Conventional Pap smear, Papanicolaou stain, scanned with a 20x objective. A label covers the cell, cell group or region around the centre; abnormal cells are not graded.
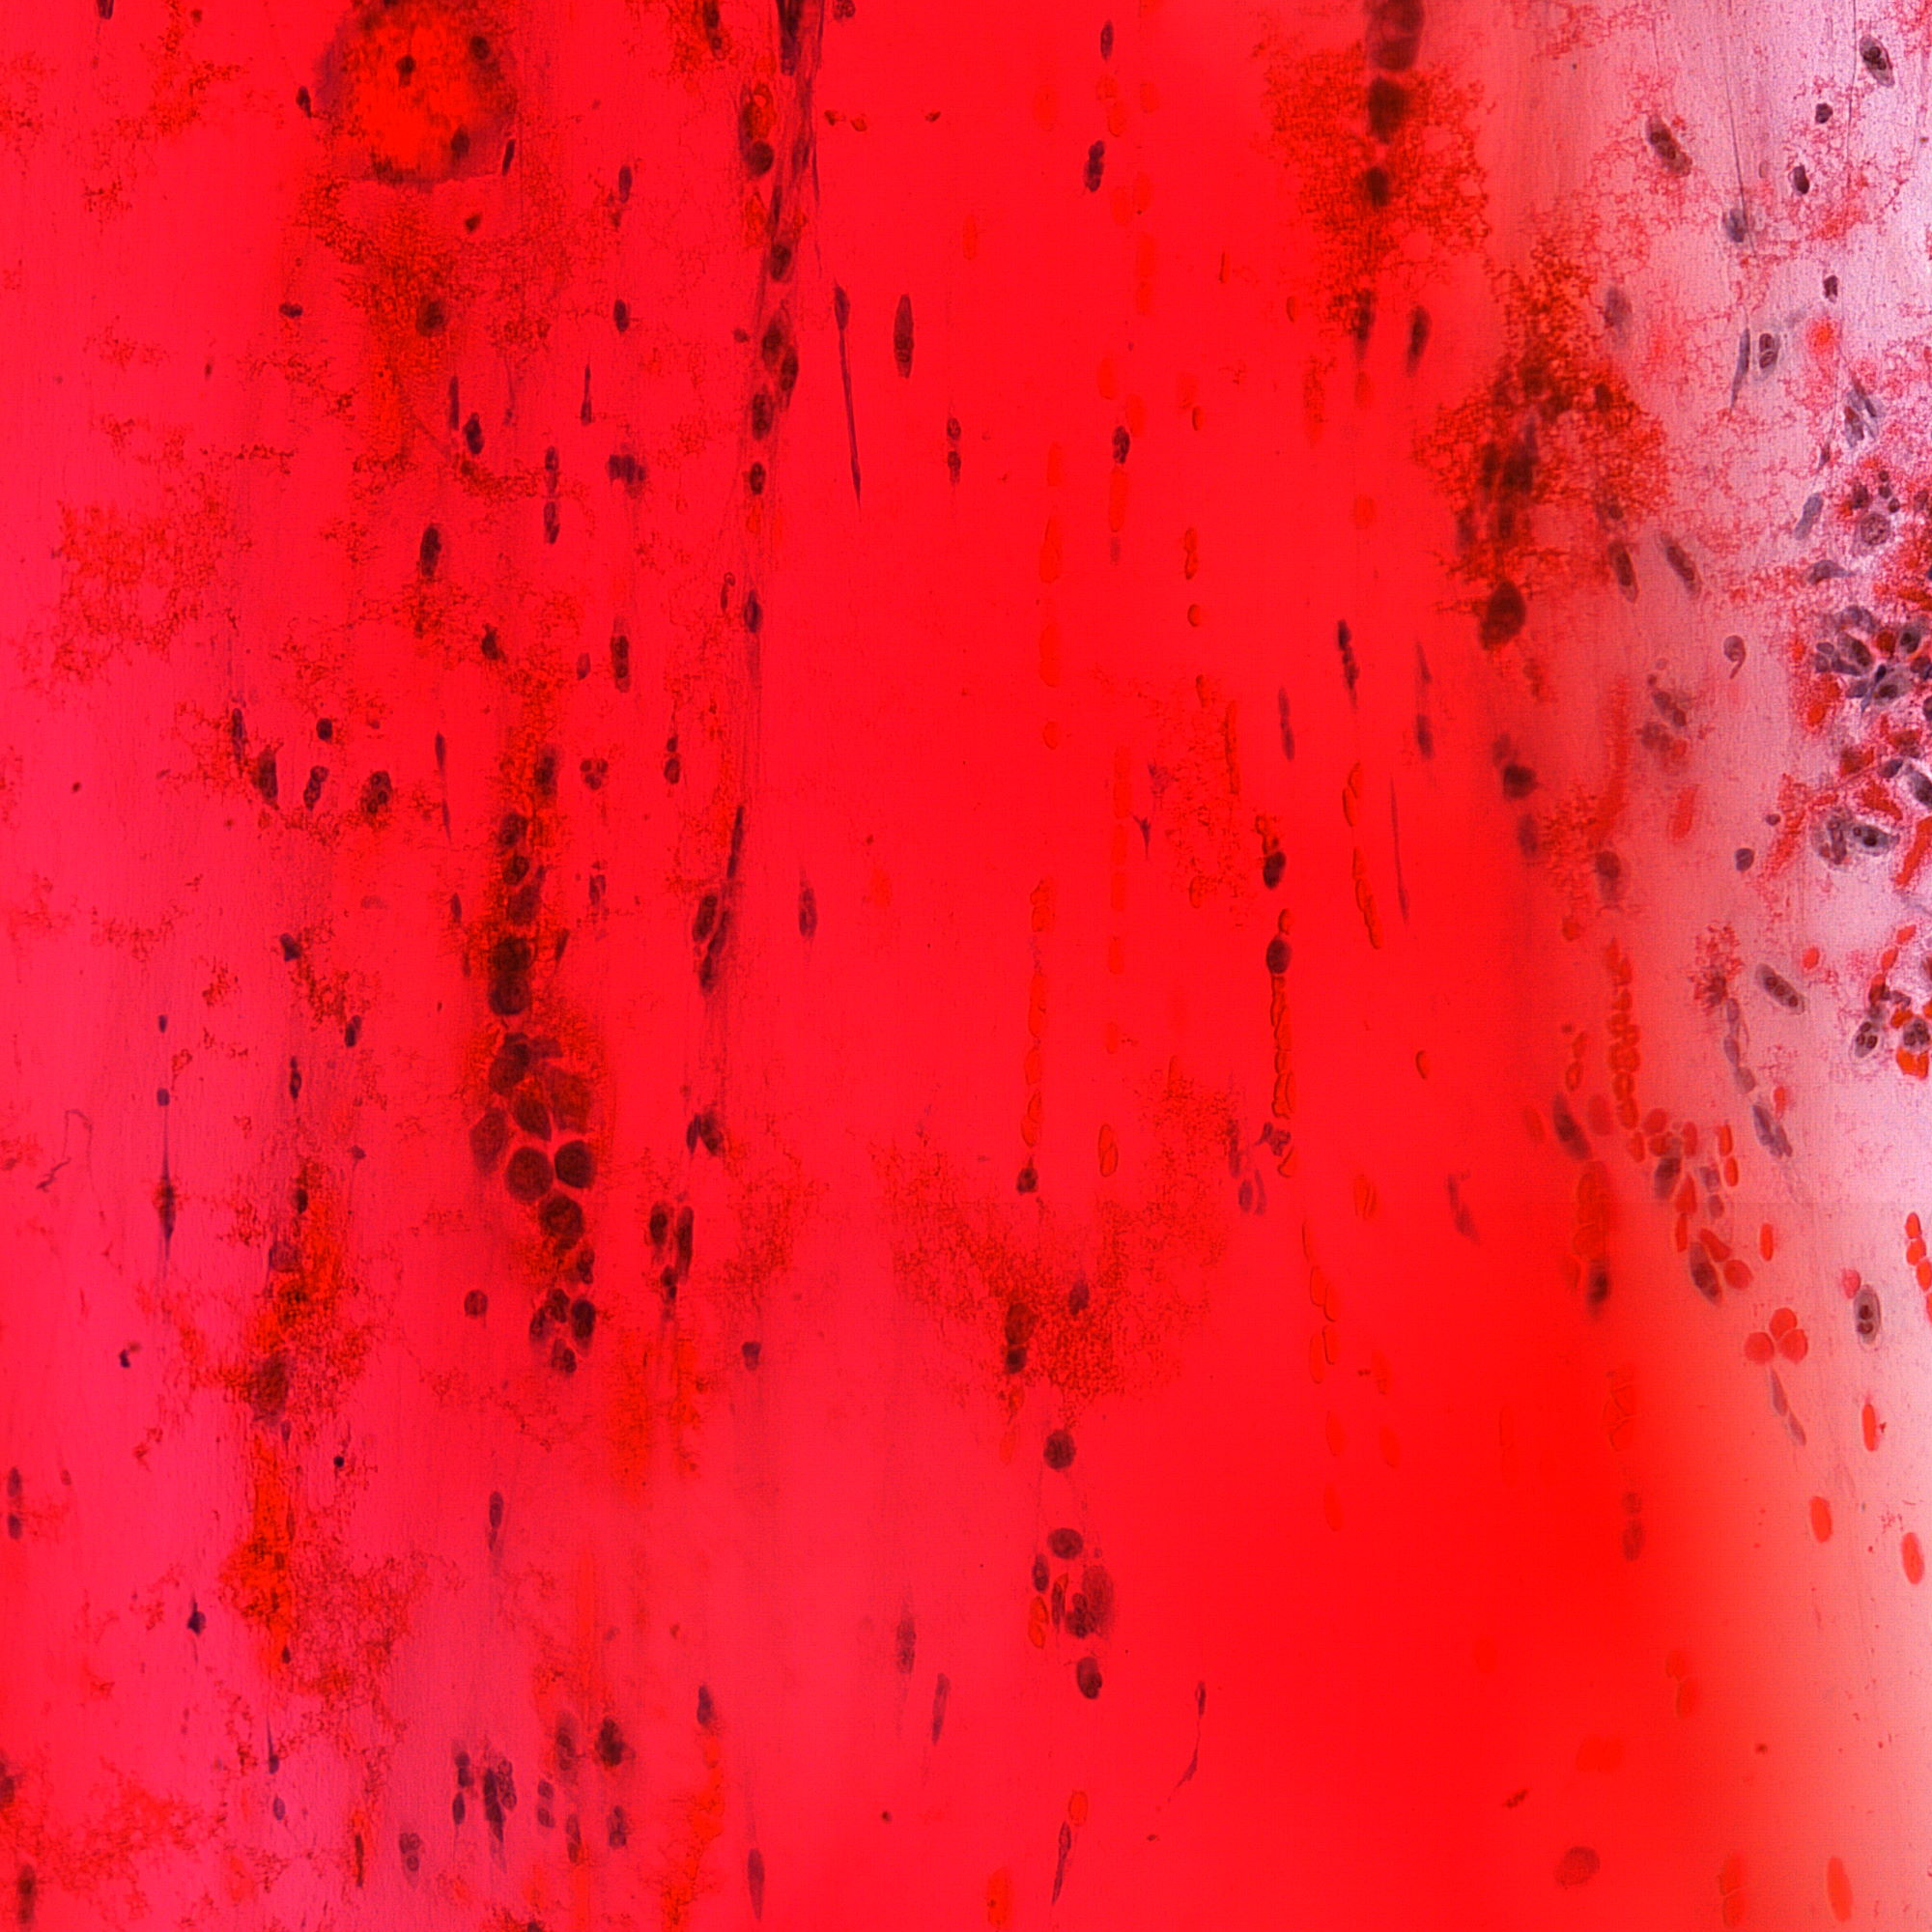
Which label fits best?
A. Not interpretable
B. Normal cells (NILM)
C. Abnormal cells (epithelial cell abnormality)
A. Not interpretable